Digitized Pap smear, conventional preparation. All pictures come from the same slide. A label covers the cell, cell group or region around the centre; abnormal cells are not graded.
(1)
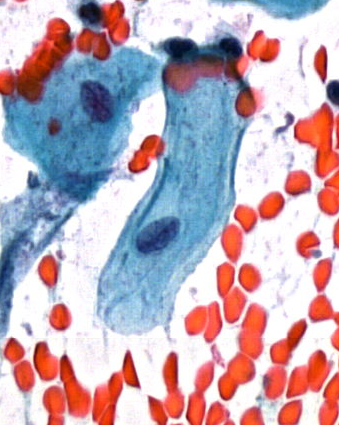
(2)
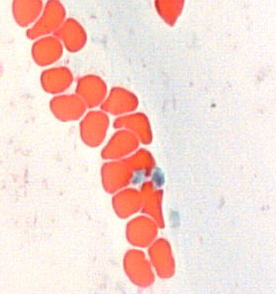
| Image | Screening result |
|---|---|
| 1 | abnormal epithelial cells |
| 2 | not suitable for evaluation |